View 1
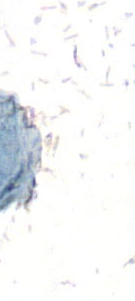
Papanicolaou-stained cervical smear.
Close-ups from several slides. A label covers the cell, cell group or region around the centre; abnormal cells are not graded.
{"screening_result": "not interpretable"}
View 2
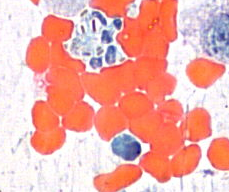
{"screening_result": "not interpretable"}
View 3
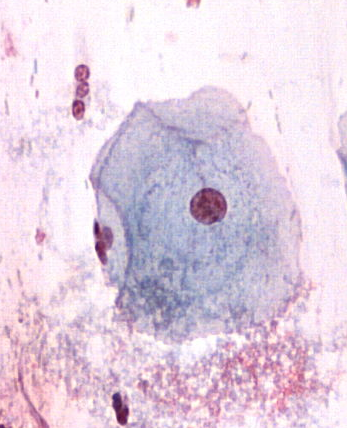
{"screening_result": "normal cells (NILM)"}